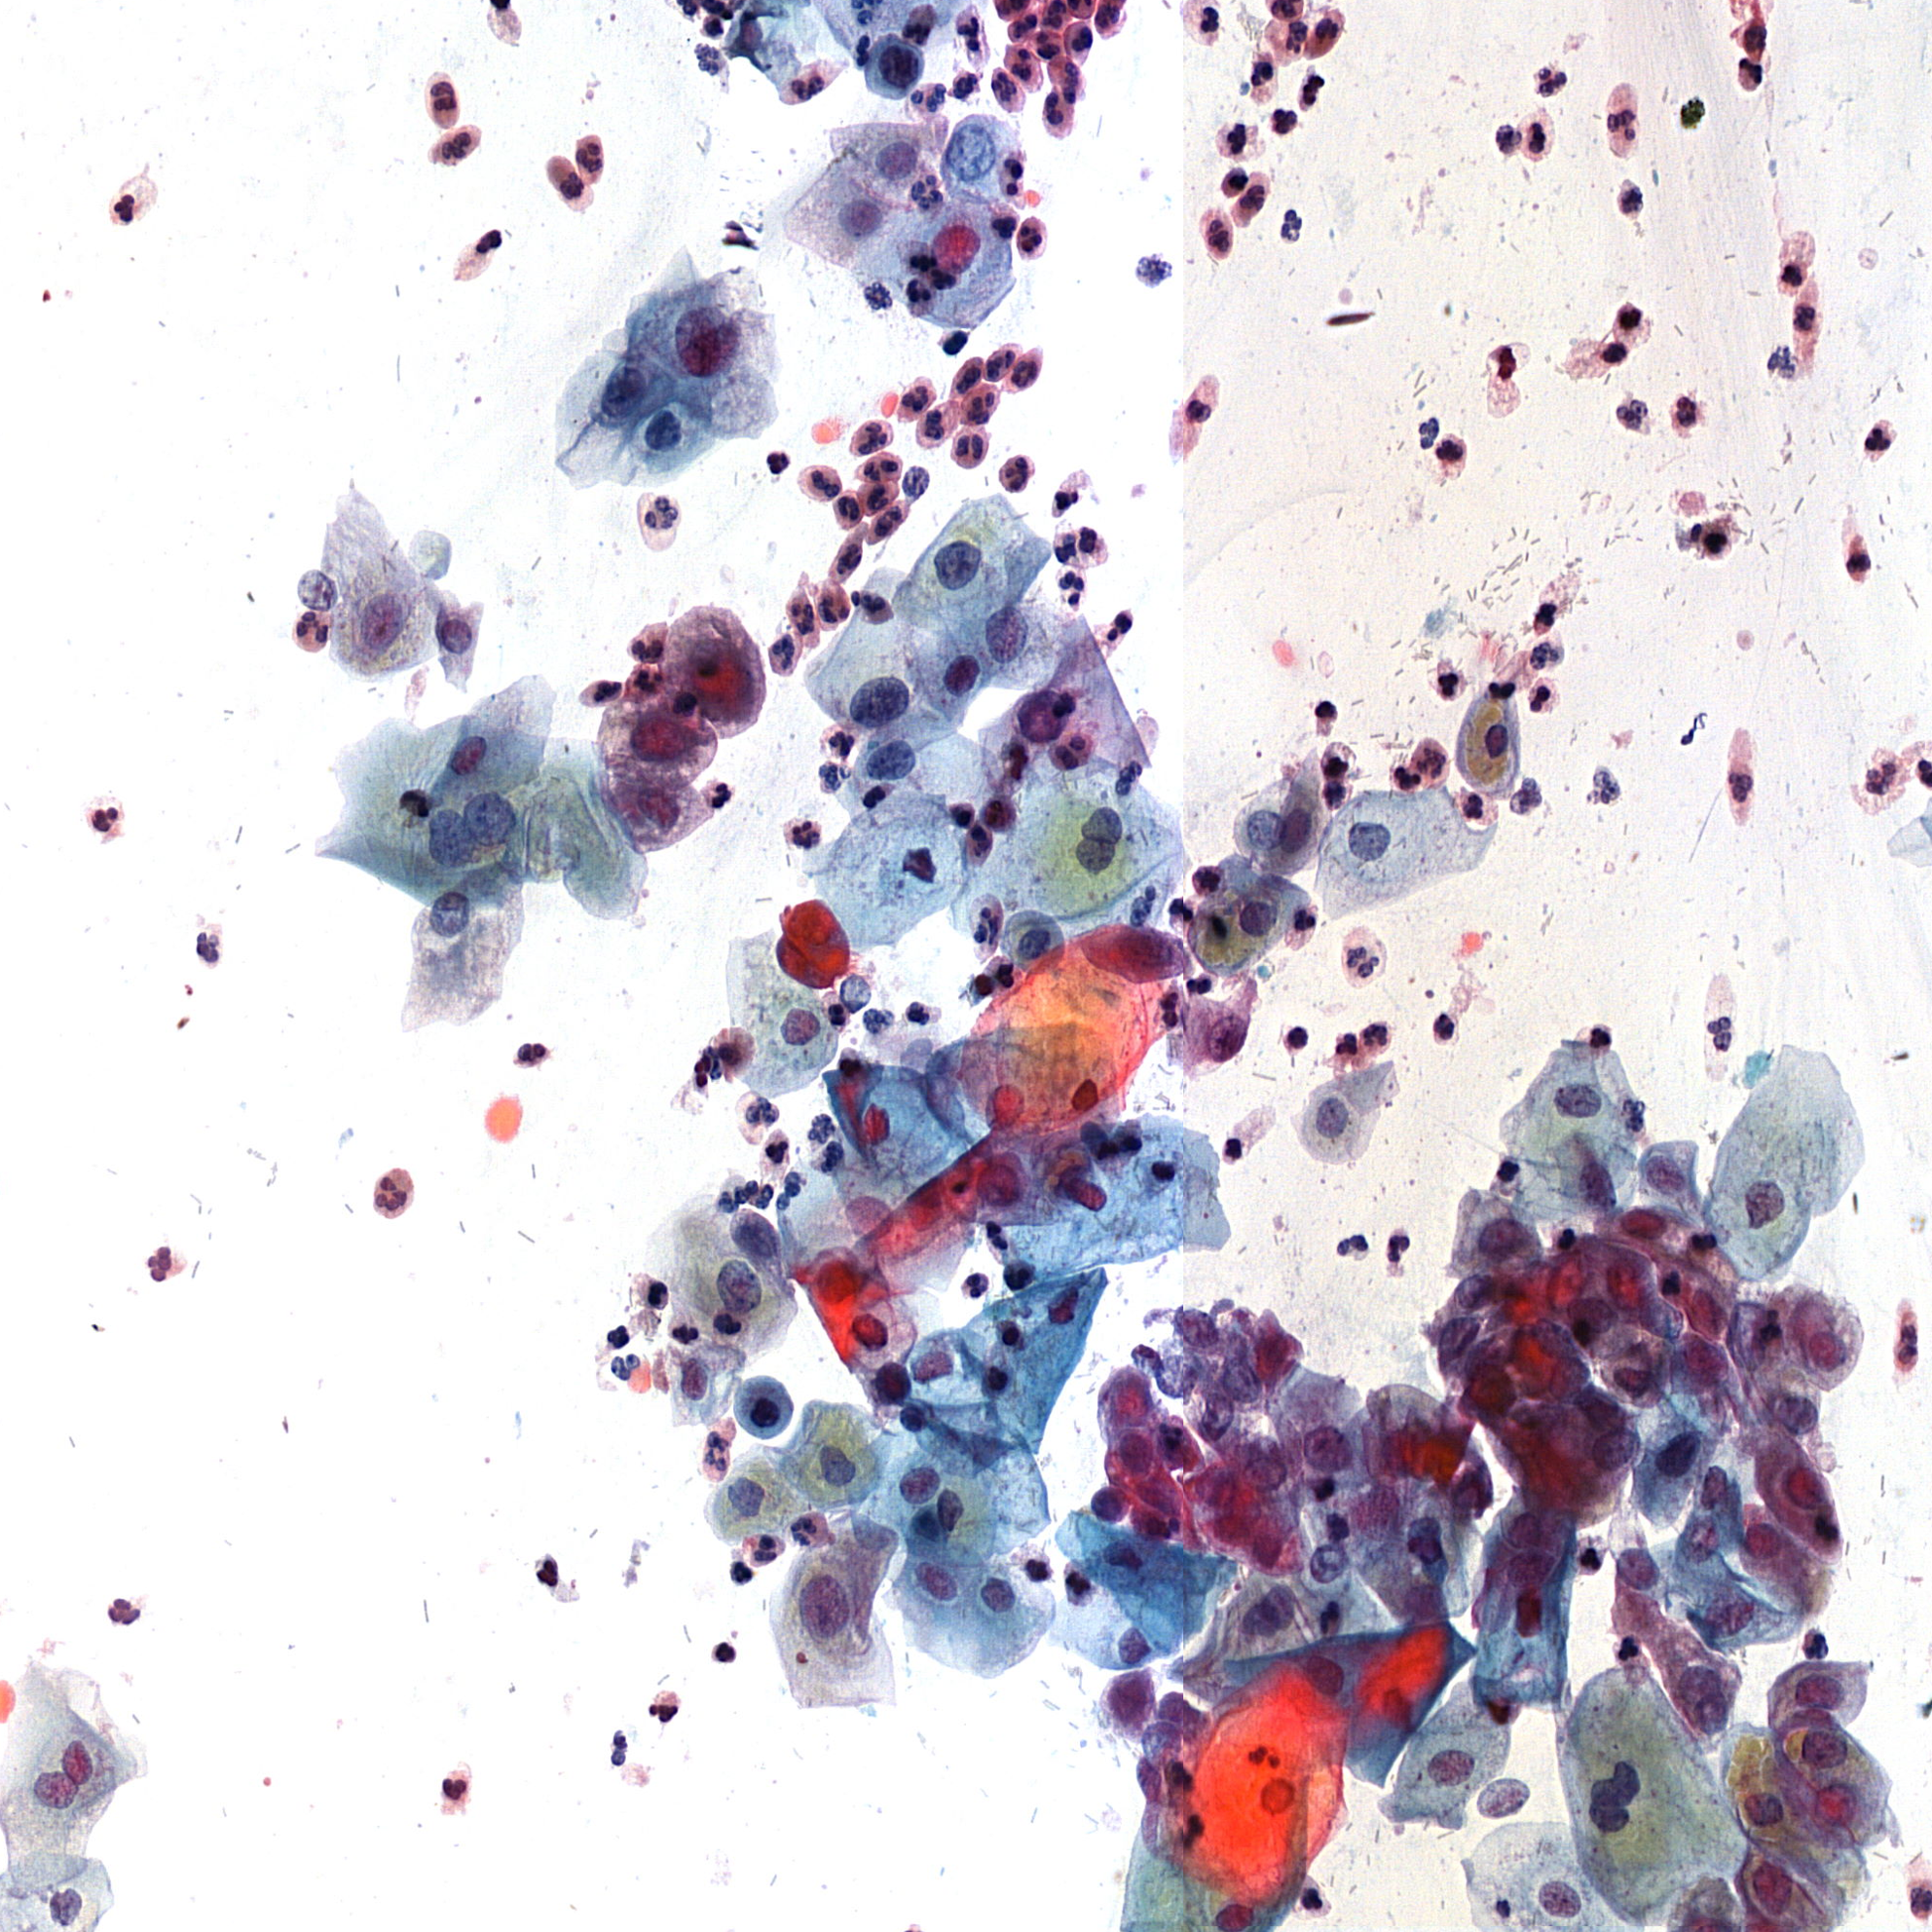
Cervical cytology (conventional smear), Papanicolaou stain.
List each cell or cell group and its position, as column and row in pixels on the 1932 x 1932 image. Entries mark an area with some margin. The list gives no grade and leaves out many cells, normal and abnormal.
1. Abnormal cells (epithelial cell abnormality): column 902, row 35
2. Normal cells (NILM): column 1261, row 830
3. Abnormal cells (epithelial cell abnormality): column 1258, row 915
4. Abnormal cells (epithelial cell abnormality): column 1793, row 1136
5. Abnormal cells (epithelial cell abnormality): column 1577, row 1268
6. Abnormal cells (epithelial cell abnormality): column 1211, row 1347
7. Abnormal cells (epithelial cell abnormality): column 1166, row 1576
8. Normal cells (NILM): column 1890, row 1868